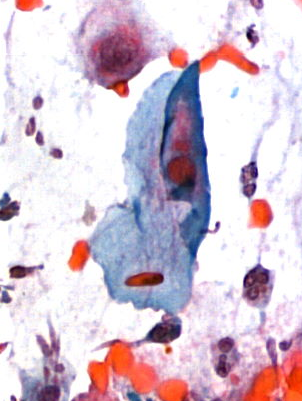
Cervical cytology (conventional smear), Papanicolaou stain.
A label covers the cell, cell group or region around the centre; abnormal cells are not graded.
Classified as not interpretable.